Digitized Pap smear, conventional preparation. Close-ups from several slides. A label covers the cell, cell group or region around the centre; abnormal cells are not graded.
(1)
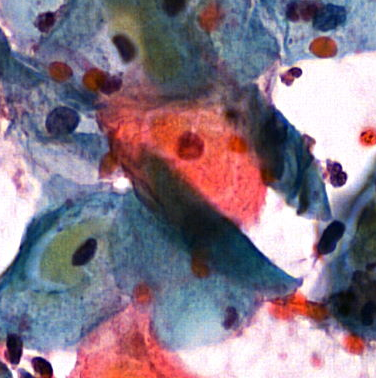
Interpretation: normal, NILM.
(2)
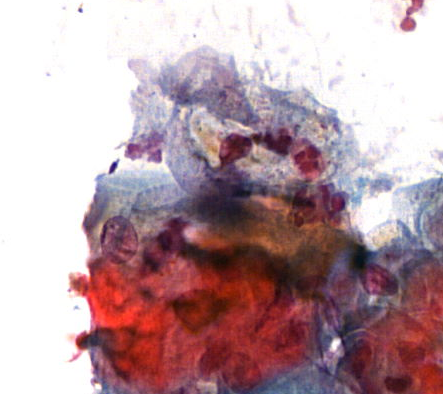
Seen here: normal, NILM.
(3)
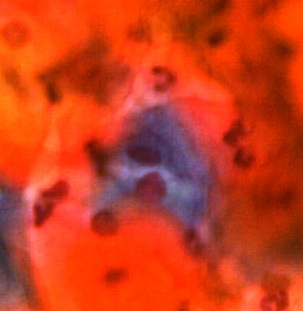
Seen here: not interpretable.
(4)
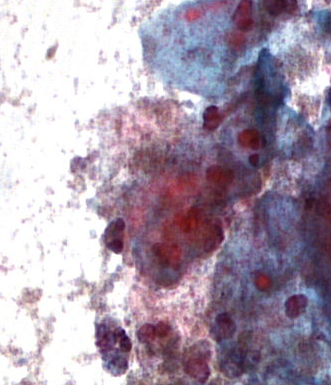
Not interpretable.